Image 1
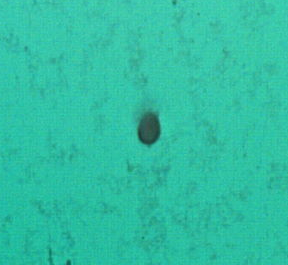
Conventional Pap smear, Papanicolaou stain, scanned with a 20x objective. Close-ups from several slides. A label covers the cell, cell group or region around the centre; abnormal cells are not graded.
Screening result: unsuitable for assessment
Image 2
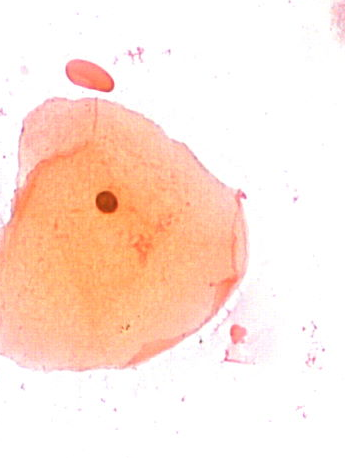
Screening result: no epithelial abnormality (NILM)
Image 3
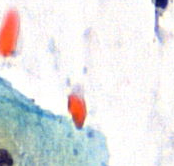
Screening result: unsuitable for assessment